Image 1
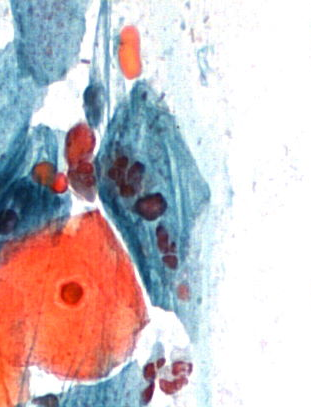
Papanicolaou-stained cervical smear.
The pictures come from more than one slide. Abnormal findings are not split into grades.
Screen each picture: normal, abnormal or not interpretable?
Classified as negative for intraepithelial lesion or malignancy (NILM).
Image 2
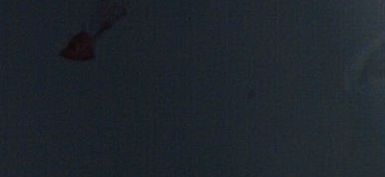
Classified as not interpretable.
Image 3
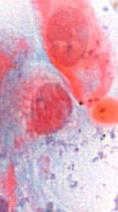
Read as abnormal cells (epithelial cell abnormality).
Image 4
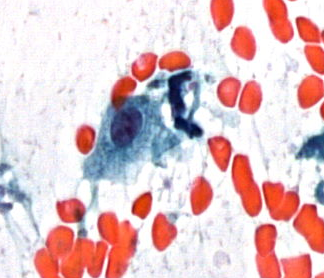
Seen here: abnormal cells (epithelial cell abnormality).
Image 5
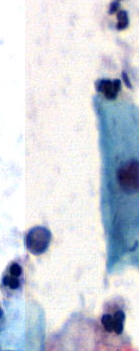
Seen here: not interpretable.